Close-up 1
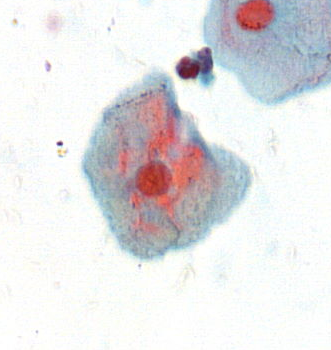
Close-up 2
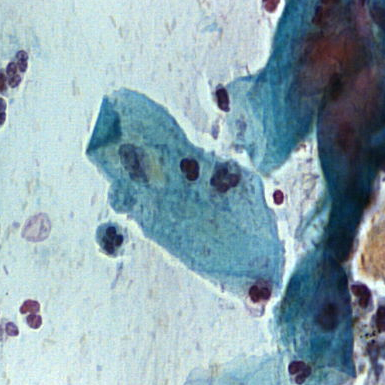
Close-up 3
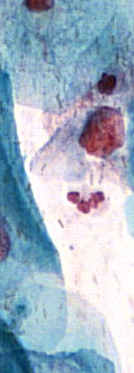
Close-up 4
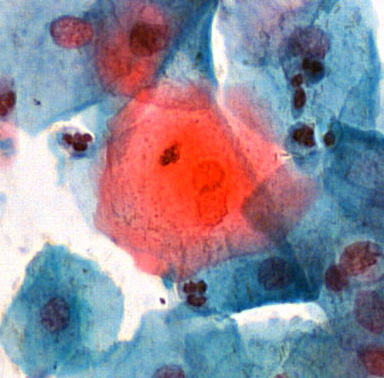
Digitized Pap smear, conventional preparation.
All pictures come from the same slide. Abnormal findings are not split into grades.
Close-up 1: negative for intraepithelial lesion or malignancy (NILM)
Close-up 2: negative for intraepithelial lesion or malignancy (NILM)
Close-up 3: abnormal cells (epithelial cell abnormality)
Close-up 4: negative for intraepithelial lesion or malignancy (NILM)